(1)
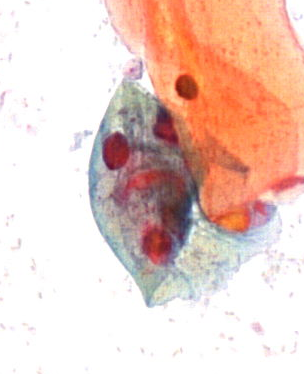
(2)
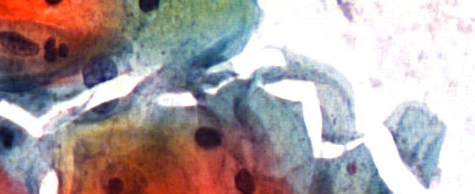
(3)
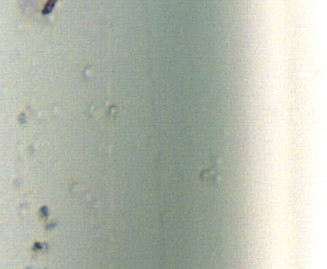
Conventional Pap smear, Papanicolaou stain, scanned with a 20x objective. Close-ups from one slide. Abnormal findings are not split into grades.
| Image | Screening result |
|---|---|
| 1 | normal cells (NILM) |
| 2 | unsuitable for assessment |
| 3 | unsuitable for assessment |